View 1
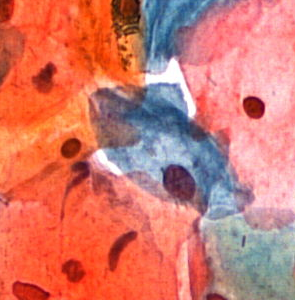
Digitized Pap smear, conventional preparation.
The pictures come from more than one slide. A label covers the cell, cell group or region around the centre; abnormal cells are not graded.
Classified as normal cells (NILM).
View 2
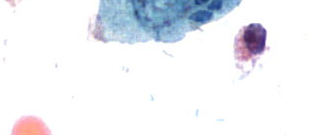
Interpretation: not suitable for evaluation.
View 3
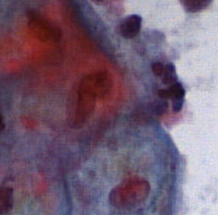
Classified as not suitable for evaluation.
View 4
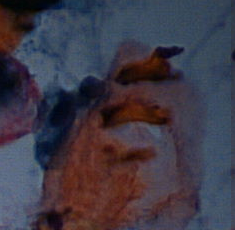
Read as normal cells (NILM).
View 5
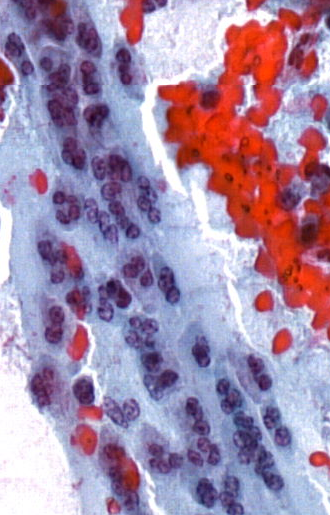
Not suitable for evaluation.
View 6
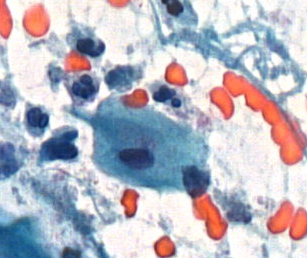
Read as normal cells (NILM).
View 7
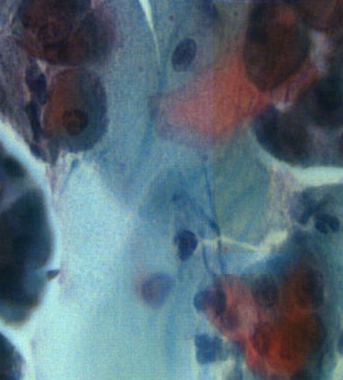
Classified as normal cells (NILM).
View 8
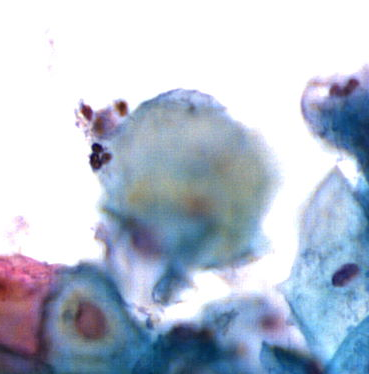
Not suitable for evaluation.